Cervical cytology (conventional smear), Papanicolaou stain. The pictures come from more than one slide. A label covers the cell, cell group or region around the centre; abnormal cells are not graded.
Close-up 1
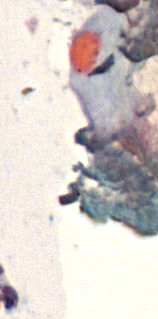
Read as negative for intraepithelial lesion or malignancy (NILM).
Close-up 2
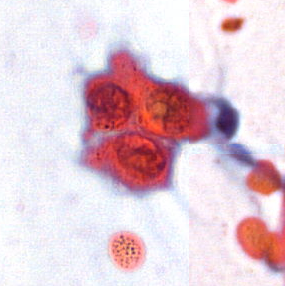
Seen here: abnormal epithelial cells.